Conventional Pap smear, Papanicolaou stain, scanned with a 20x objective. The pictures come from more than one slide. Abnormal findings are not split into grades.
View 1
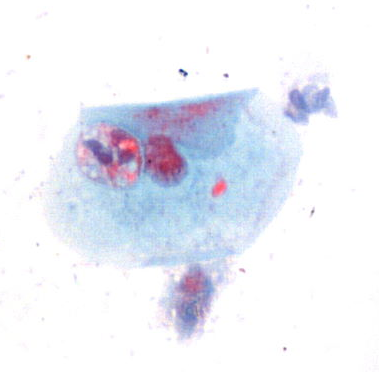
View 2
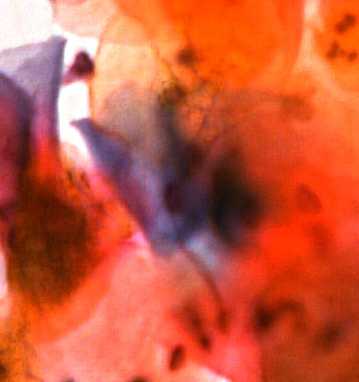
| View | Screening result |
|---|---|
| 1 | abnormal epithelial cells |
| 2 | unsuitable for assessment |